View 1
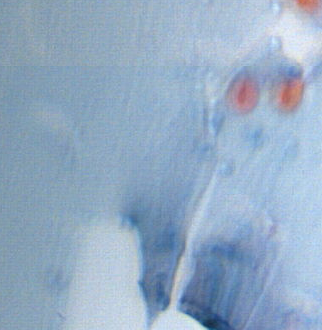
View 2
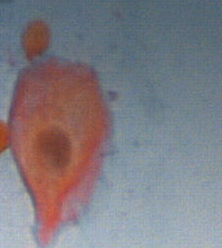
Conventional Pap smear, Papanicolaou stain, scanned with a 20x objective.
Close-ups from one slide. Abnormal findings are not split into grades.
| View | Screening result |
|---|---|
| 1 | unsuitable for assessment |
| 2 | negative for intraepithelial lesion or malignancy (NILM) |